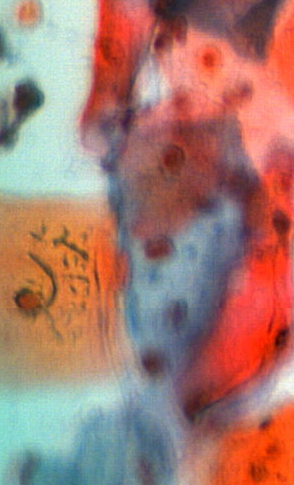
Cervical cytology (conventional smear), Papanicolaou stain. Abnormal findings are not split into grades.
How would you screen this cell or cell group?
Classified as not interpretable.